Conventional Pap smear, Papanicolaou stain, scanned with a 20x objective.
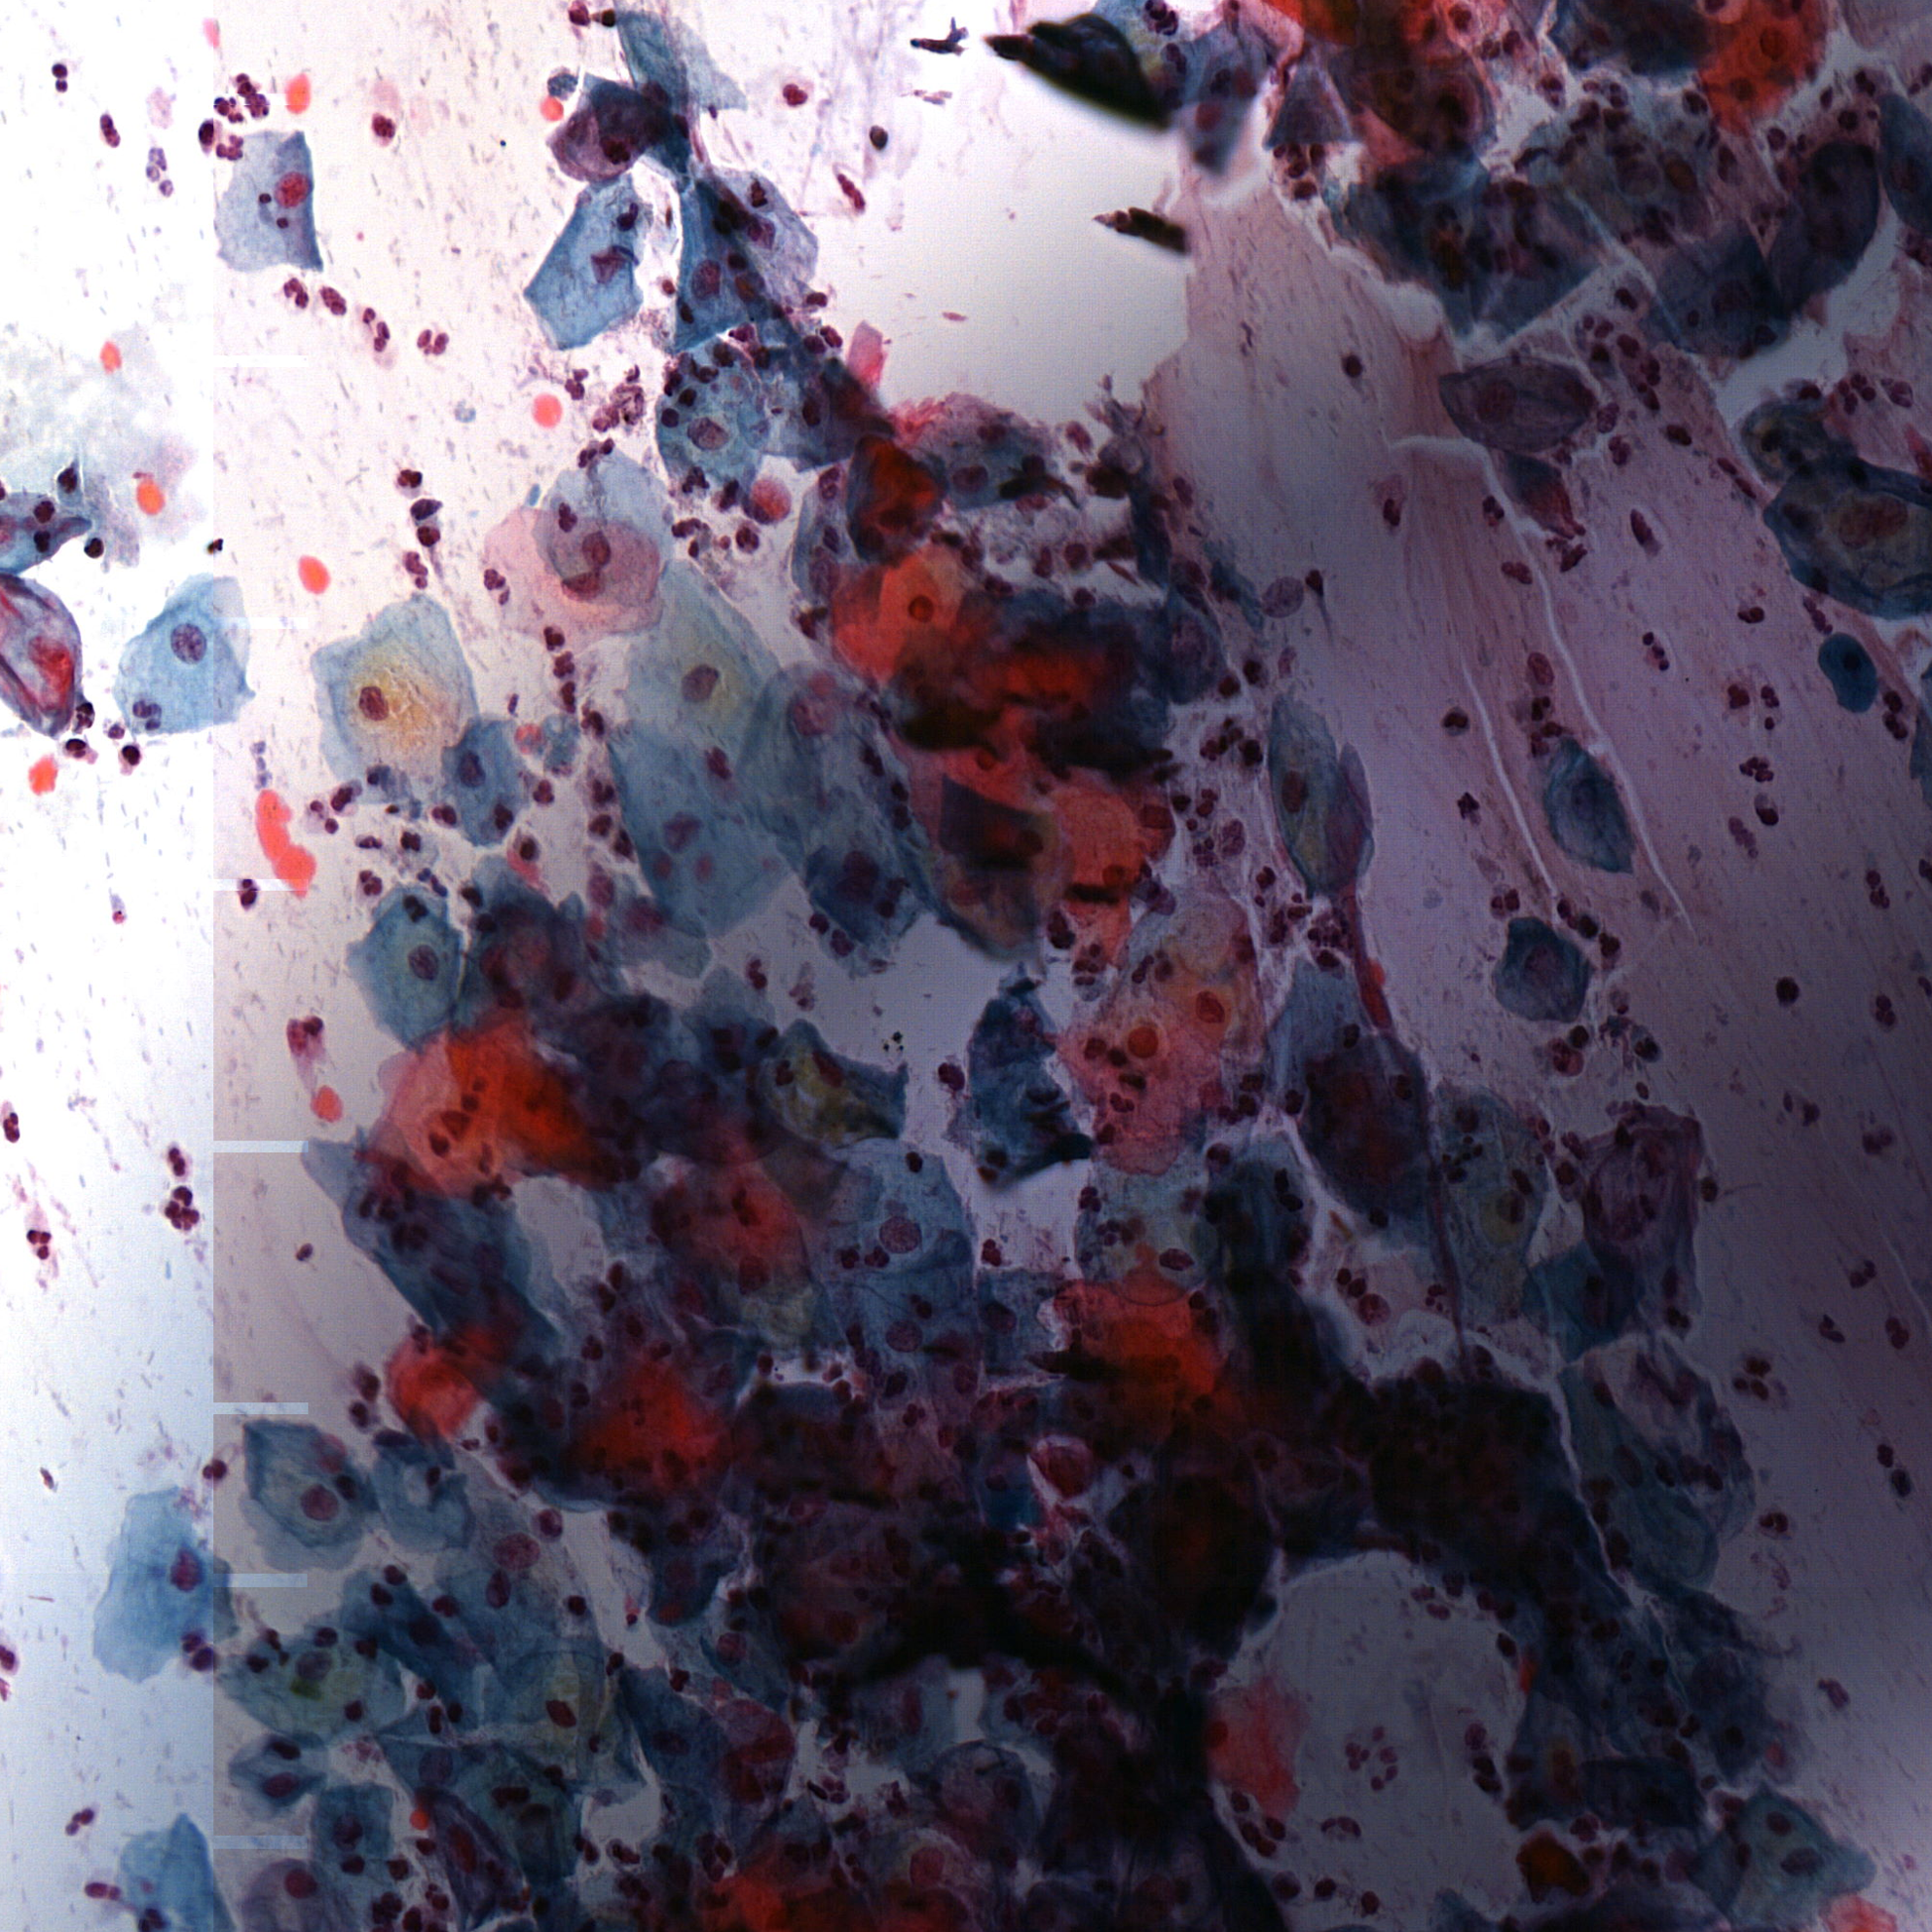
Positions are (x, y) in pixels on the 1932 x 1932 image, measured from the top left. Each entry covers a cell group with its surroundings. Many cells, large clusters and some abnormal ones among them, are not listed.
Normal, NILM at (267, 200)
Normal, NILM at (576, 546)
Normal, NILM at (399, 700)